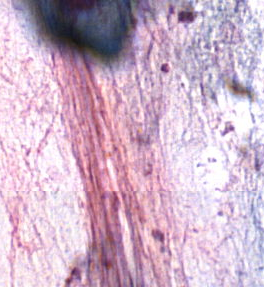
Papanicolaou-stained cervical smear.
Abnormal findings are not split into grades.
Screening result: not suitable for evaluation